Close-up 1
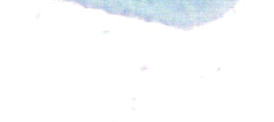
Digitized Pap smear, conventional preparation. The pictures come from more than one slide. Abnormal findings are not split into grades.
Seen here: not interpretable.
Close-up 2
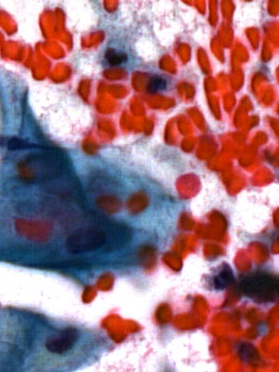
No epithelial abnormality (NILM).